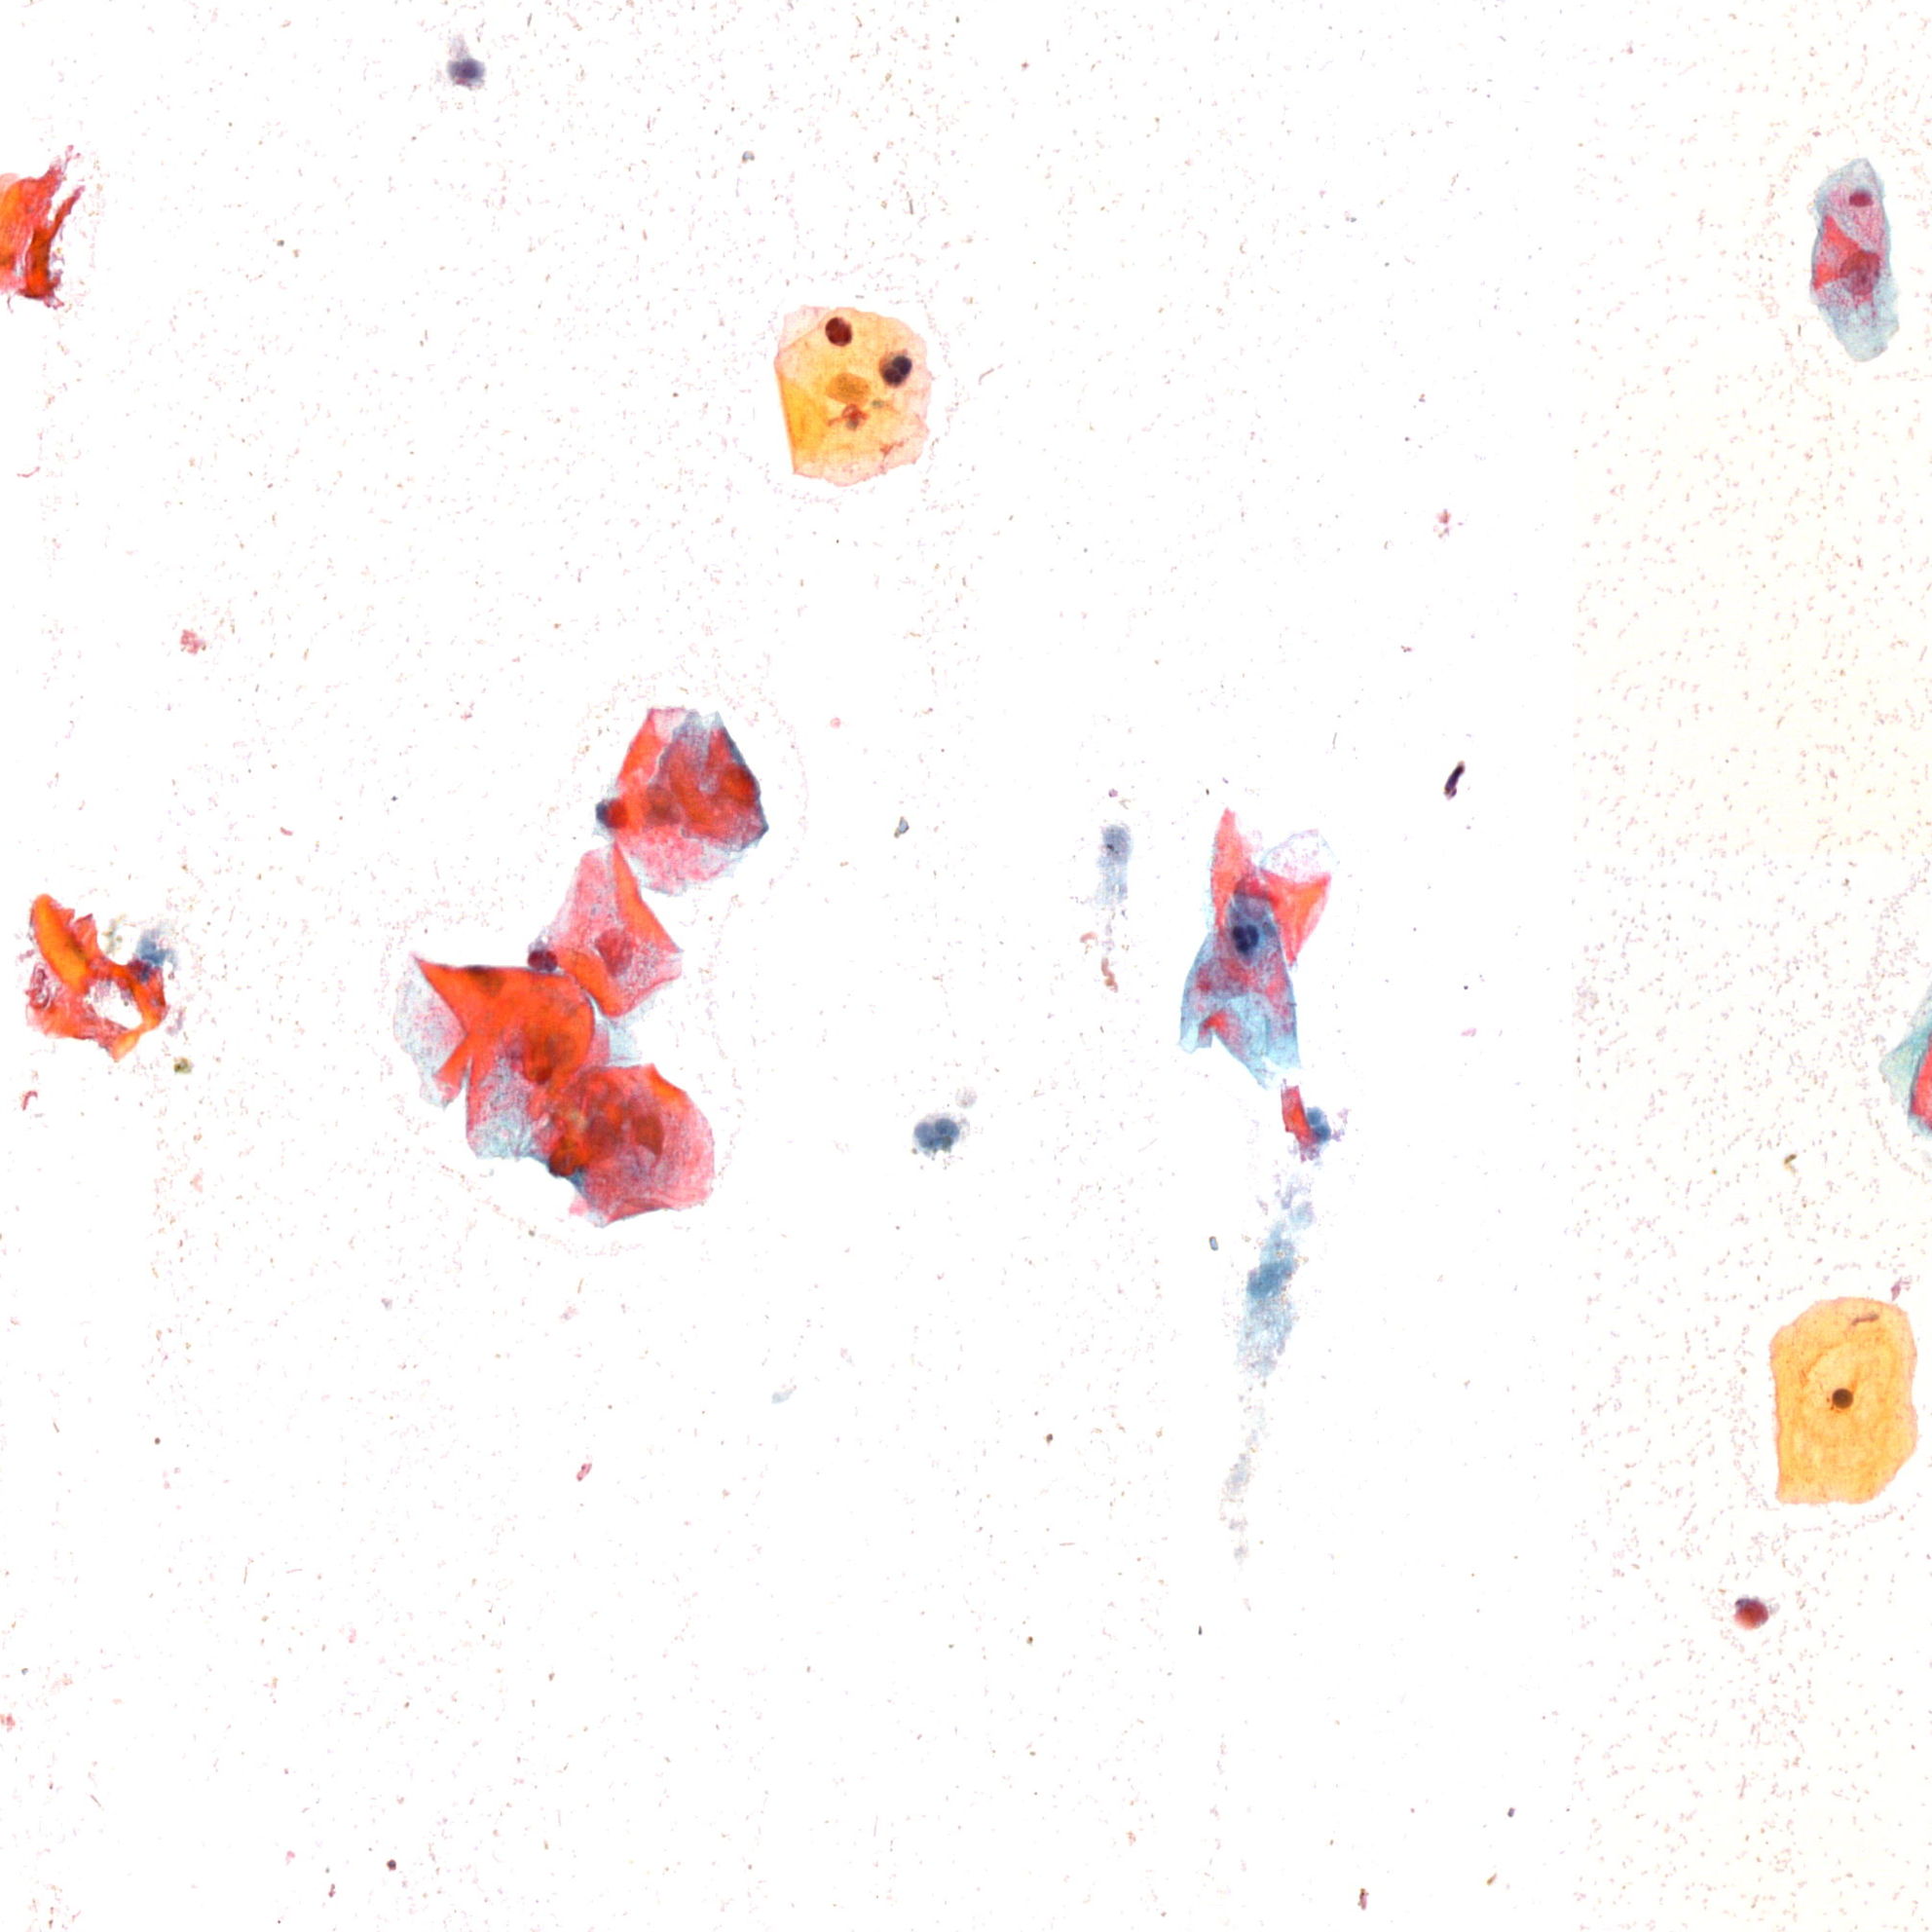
Digitized Pap smear, conventional preparation.
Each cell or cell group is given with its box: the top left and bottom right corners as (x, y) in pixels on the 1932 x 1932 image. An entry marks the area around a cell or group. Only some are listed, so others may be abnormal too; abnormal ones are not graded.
No epithelial abnormality (NILM) at (696, 208), (1020, 563)